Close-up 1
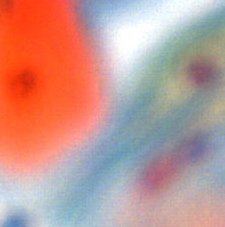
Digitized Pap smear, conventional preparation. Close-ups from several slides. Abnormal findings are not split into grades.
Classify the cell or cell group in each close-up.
Seen here: not suitable for evaluation.
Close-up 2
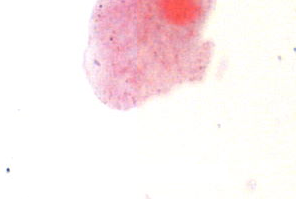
Classified as not suitable for evaluation.
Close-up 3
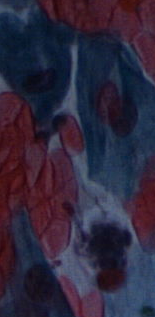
Classified as normal cells (NILM).